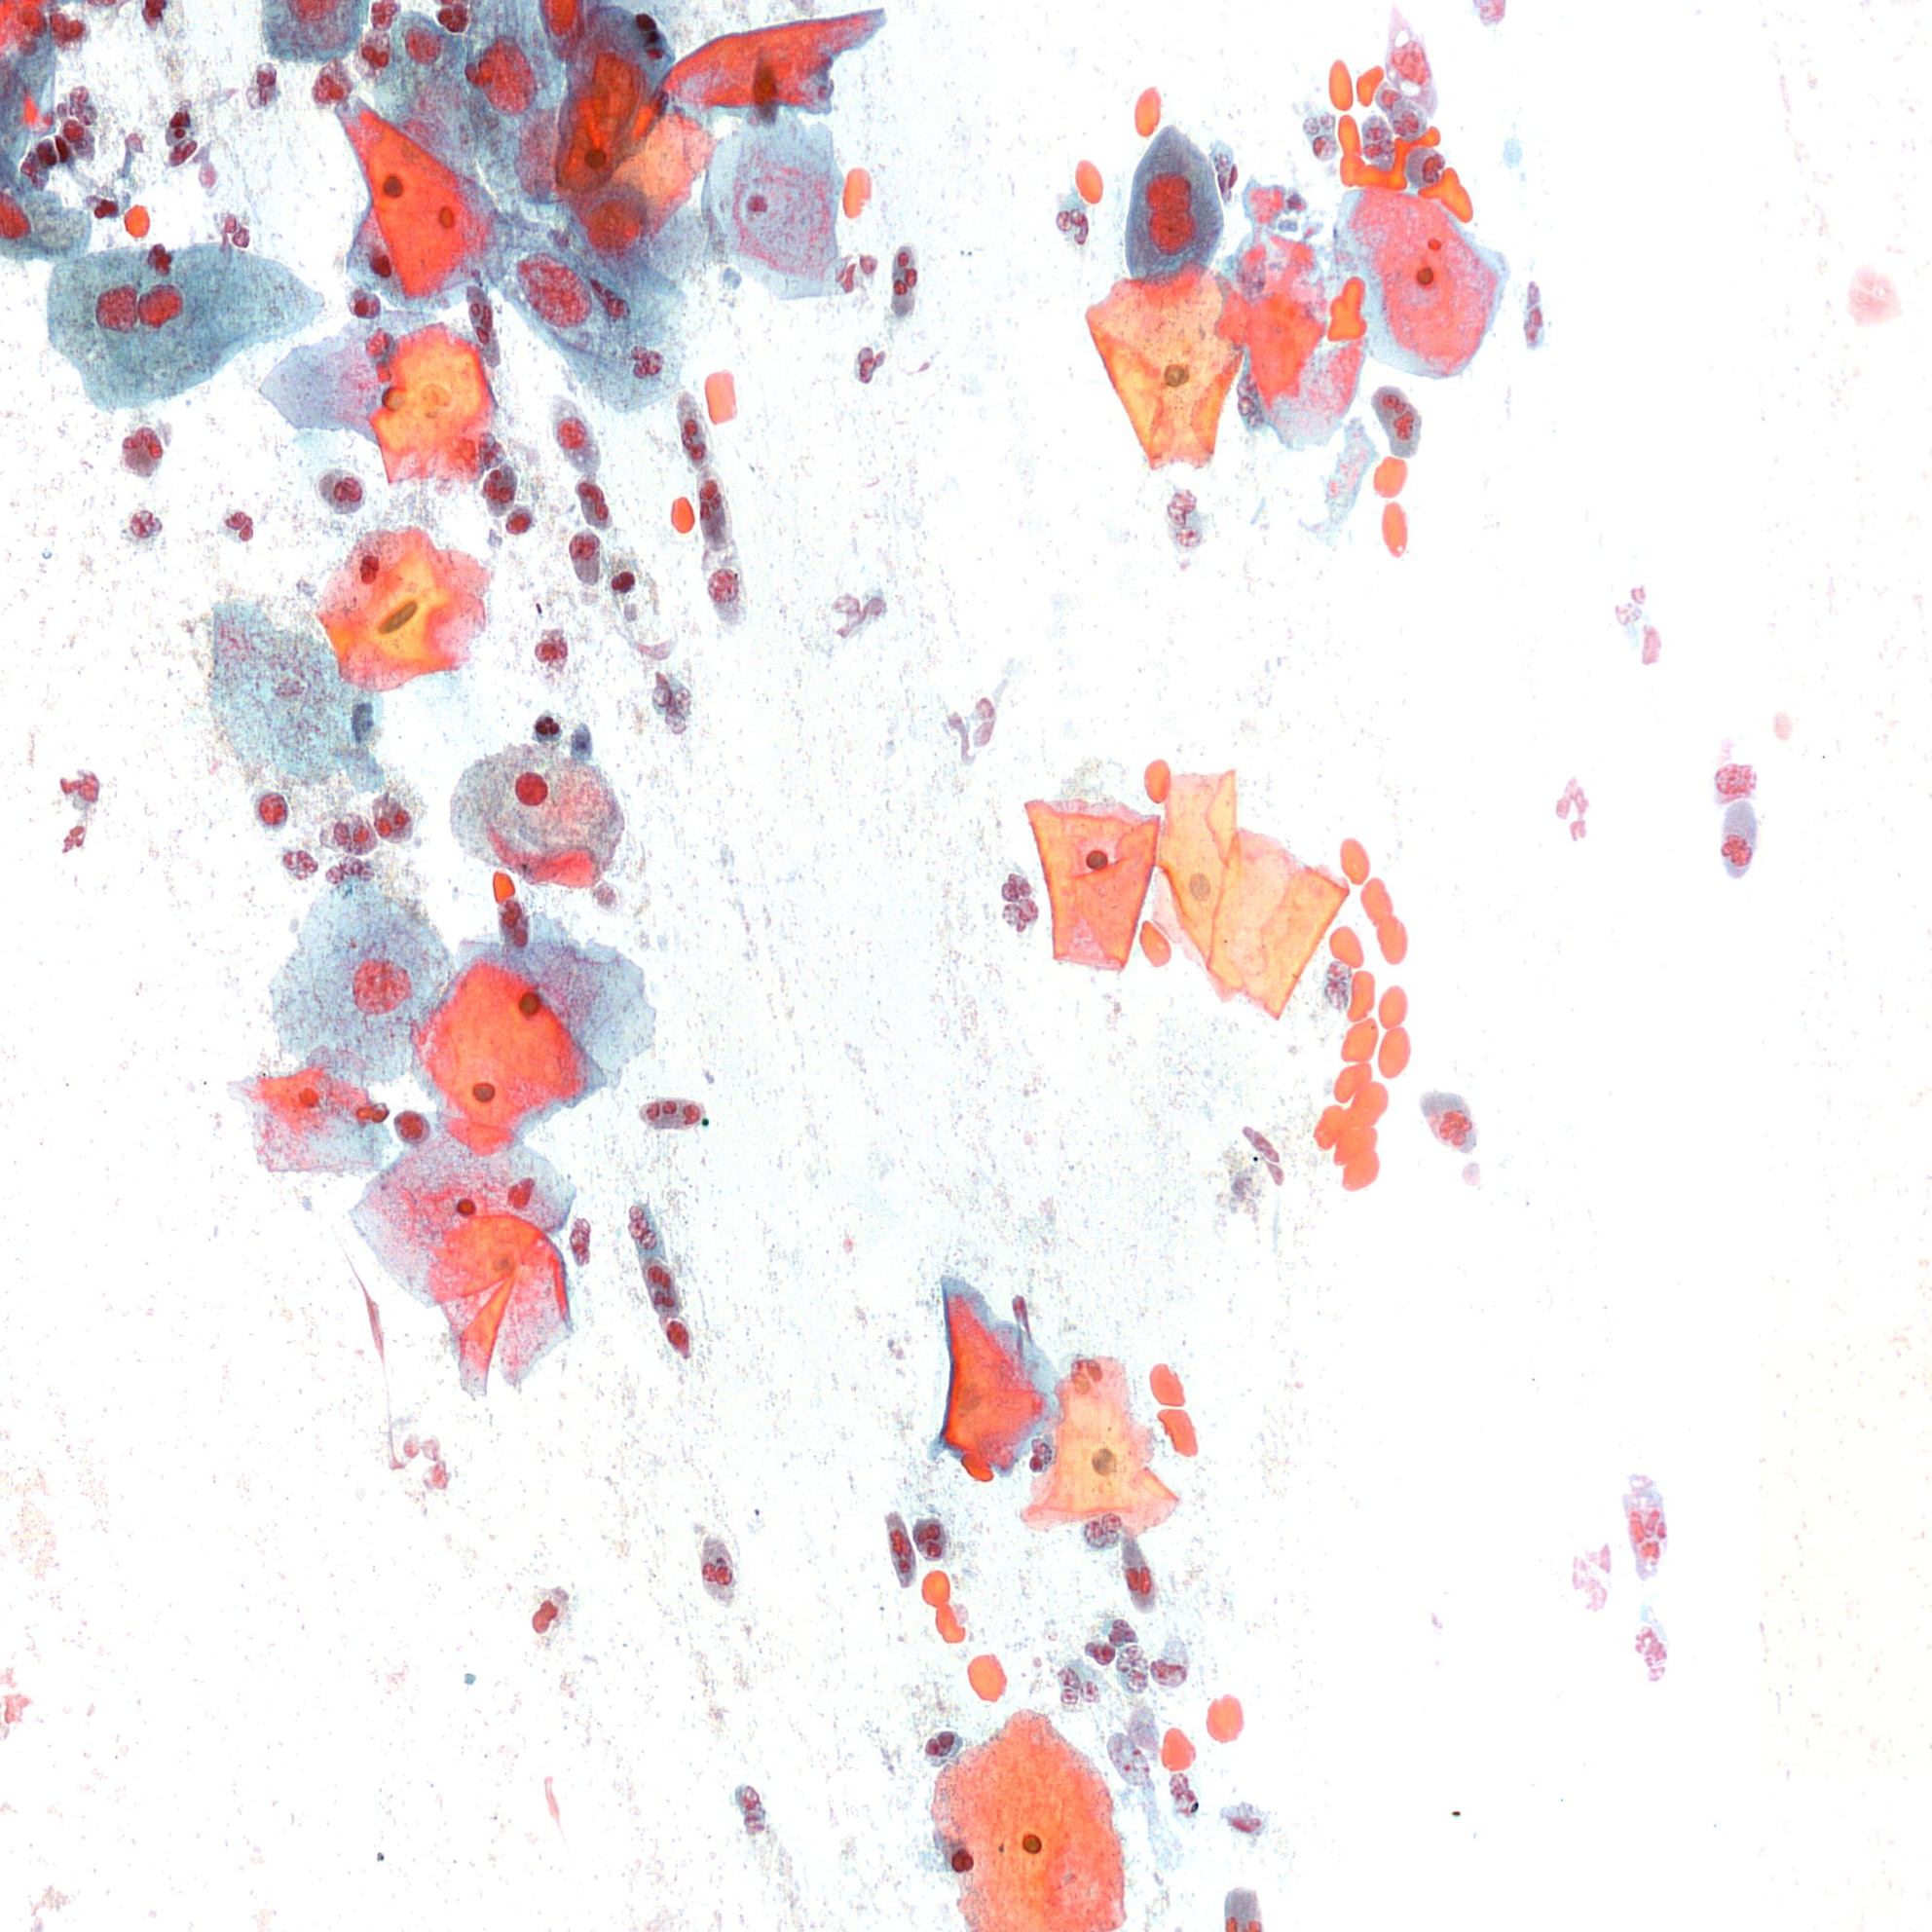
Conventional Pap smear, Papanicolaou stain, scanned with a 20x objective.
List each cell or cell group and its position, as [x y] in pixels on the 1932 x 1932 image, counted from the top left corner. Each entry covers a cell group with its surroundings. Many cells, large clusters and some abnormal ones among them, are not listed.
Not interpretable at [327 26]
Not interpretable at [27 49]
Normal, NILM at [773 213]
Normal, NILM at [1422 248]
Abnormal cells (epithelial cell abnormality) at [194 323]
Normal, NILM at [400 412]
Normal, NILM at [409 607]
Normal, NILM at [545 822]
Normal, NILM at [523 1037]
Normal, NILM at [491 1278]
Normal, NILM at [1105 1482]
Normal, NILM at [1036 1802]